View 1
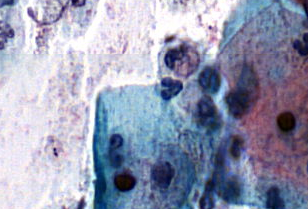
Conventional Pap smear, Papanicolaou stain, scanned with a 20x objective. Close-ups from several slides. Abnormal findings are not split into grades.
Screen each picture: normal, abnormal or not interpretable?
Classified as not interpretable.
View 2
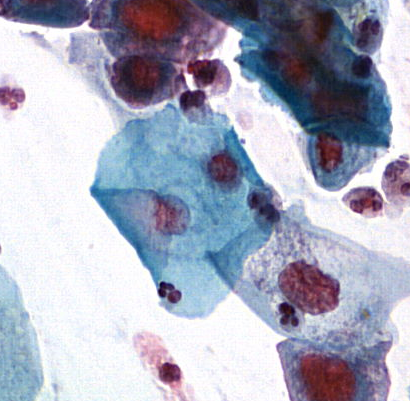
Abnormal cells (epithelial cell abnormality).
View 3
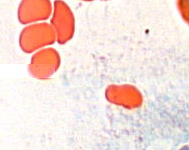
Seen here: not interpretable.
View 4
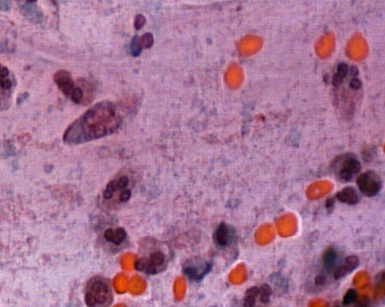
Classified as not interpretable.
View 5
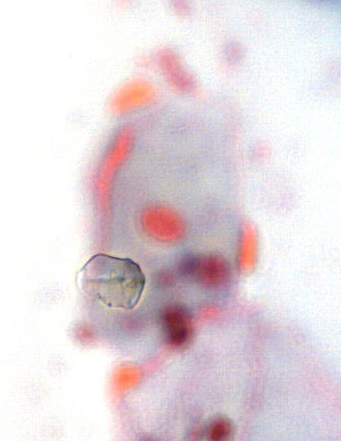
Not interpretable.